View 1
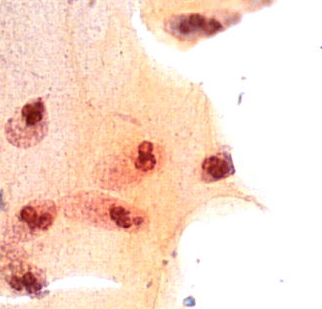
Conventional Pap smear, Papanicolaou stain, scanned with a 20x objective.
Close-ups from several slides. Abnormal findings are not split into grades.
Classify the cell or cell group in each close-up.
Read as epithelial cell abnormality.
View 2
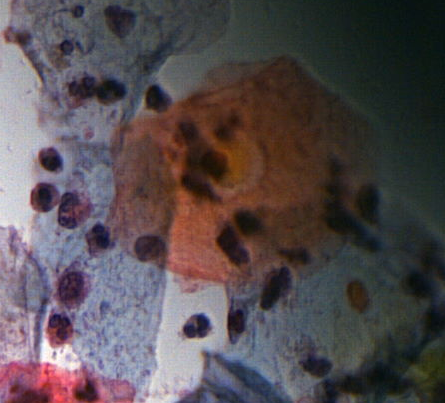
Interpretation: no epithelial abnormality (NILM).
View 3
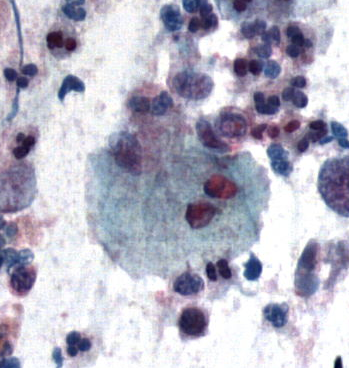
Interpretation: no epithelial abnormality (NILM).
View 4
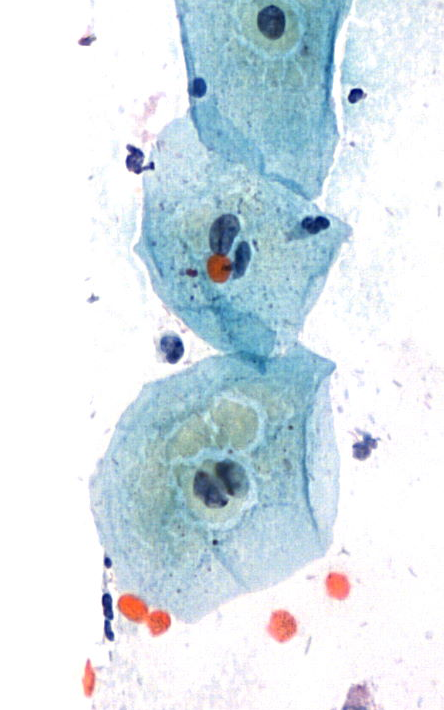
Classified as no epithelial abnormality (NILM).
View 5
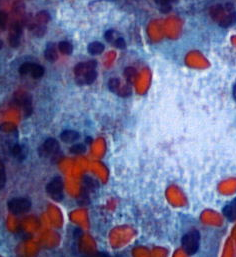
Not interpretable.
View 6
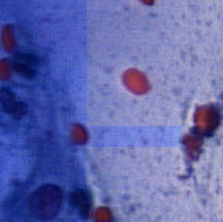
Seen here: not interpretable.